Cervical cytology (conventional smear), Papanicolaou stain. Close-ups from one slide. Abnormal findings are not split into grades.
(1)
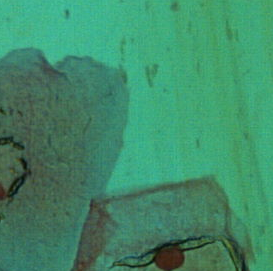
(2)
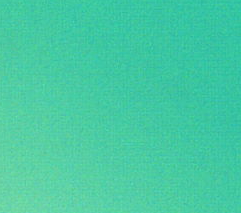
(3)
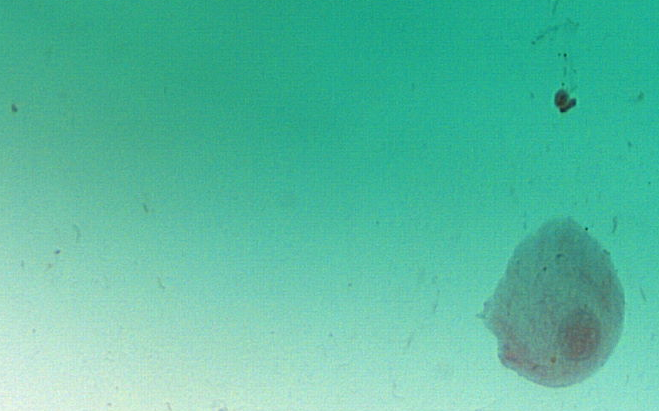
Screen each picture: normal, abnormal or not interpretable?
Image 1: unsuitable for assessment
Image 2: unsuitable for assessment
Image 3: unsuitable for assessment